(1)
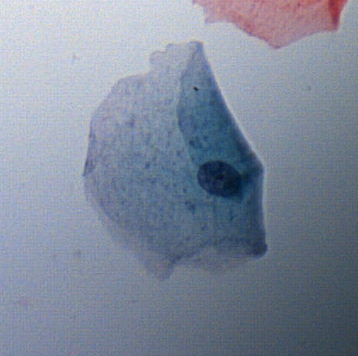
Digitized Pap smear, conventional preparation.
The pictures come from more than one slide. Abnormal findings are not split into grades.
Screening result: no epithelial abnormality (NILM)
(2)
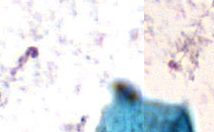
Screening result: unsuitable for assessment
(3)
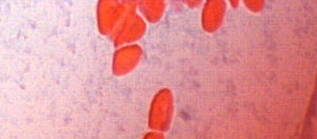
Screening result: unsuitable for assessment
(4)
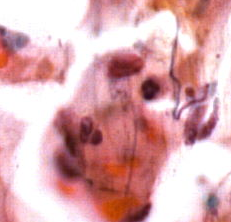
Screening result: unsuitable for assessment
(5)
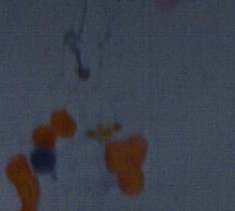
Screening result: unsuitable for assessment
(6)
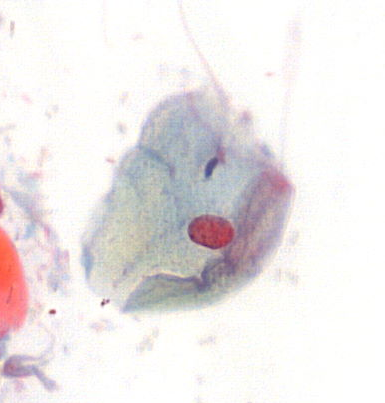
Screening result: no epithelial abnormality (NILM)